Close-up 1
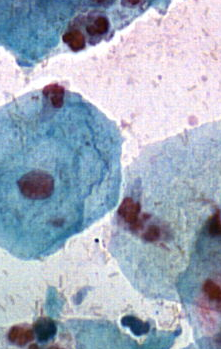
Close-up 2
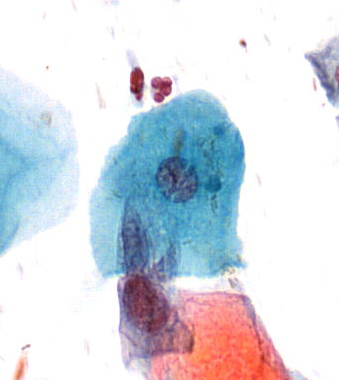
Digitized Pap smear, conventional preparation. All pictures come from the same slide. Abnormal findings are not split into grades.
Close-up 1: no epithelial abnormality (NILM)
Close-up 2: abnormal cells (epithelial cell abnormality)